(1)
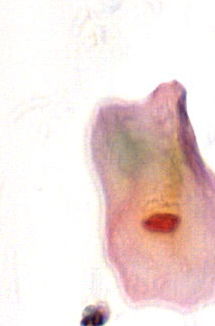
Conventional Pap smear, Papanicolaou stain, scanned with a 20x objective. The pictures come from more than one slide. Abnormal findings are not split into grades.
Read as negative for intraepithelial lesion or malignancy (NILM).
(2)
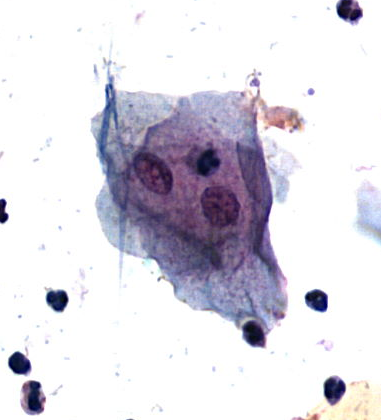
Interpretation: negative for intraepithelial lesion or malignancy (NILM).
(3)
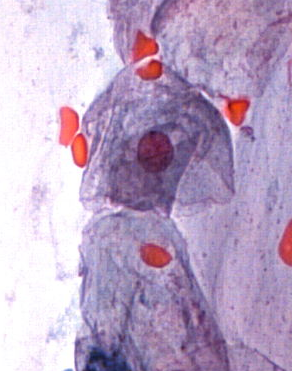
Seen here: negative for intraepithelial lesion or malignancy (NILM).
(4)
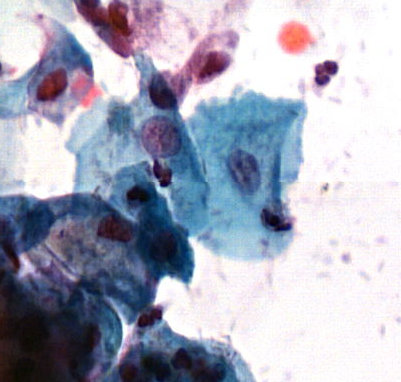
Negative for intraepithelial lesion or malignancy (NILM).
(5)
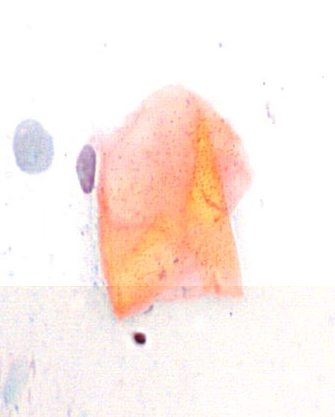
Seen here: not suitable for evaluation.